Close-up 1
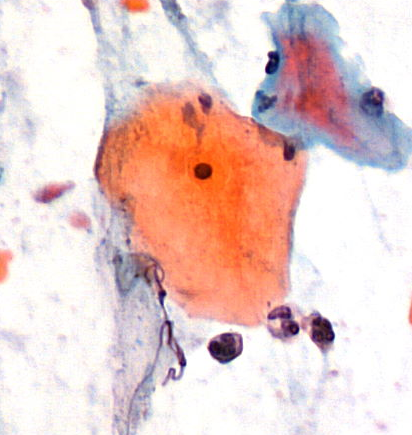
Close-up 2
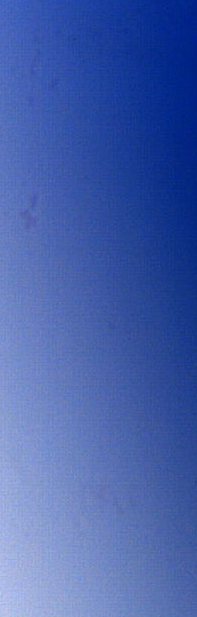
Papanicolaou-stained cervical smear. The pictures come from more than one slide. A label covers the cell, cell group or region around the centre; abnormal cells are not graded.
Close-up 1: no epithelial abnormality (NILM)
Close-up 2: unsuitable for assessment